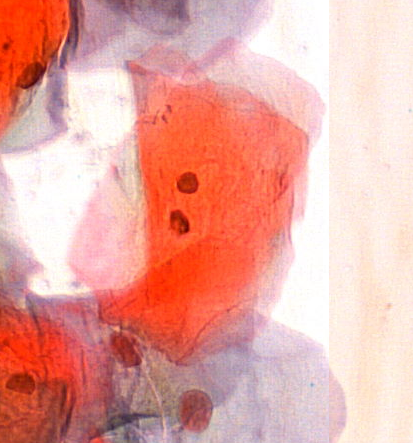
Conventional Pap smear, Papanicolaou stain, scanned with a 20x objective.
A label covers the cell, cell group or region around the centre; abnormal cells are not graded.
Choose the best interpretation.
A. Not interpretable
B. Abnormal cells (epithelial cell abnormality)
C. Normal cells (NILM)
C. Normal cells (NILM)